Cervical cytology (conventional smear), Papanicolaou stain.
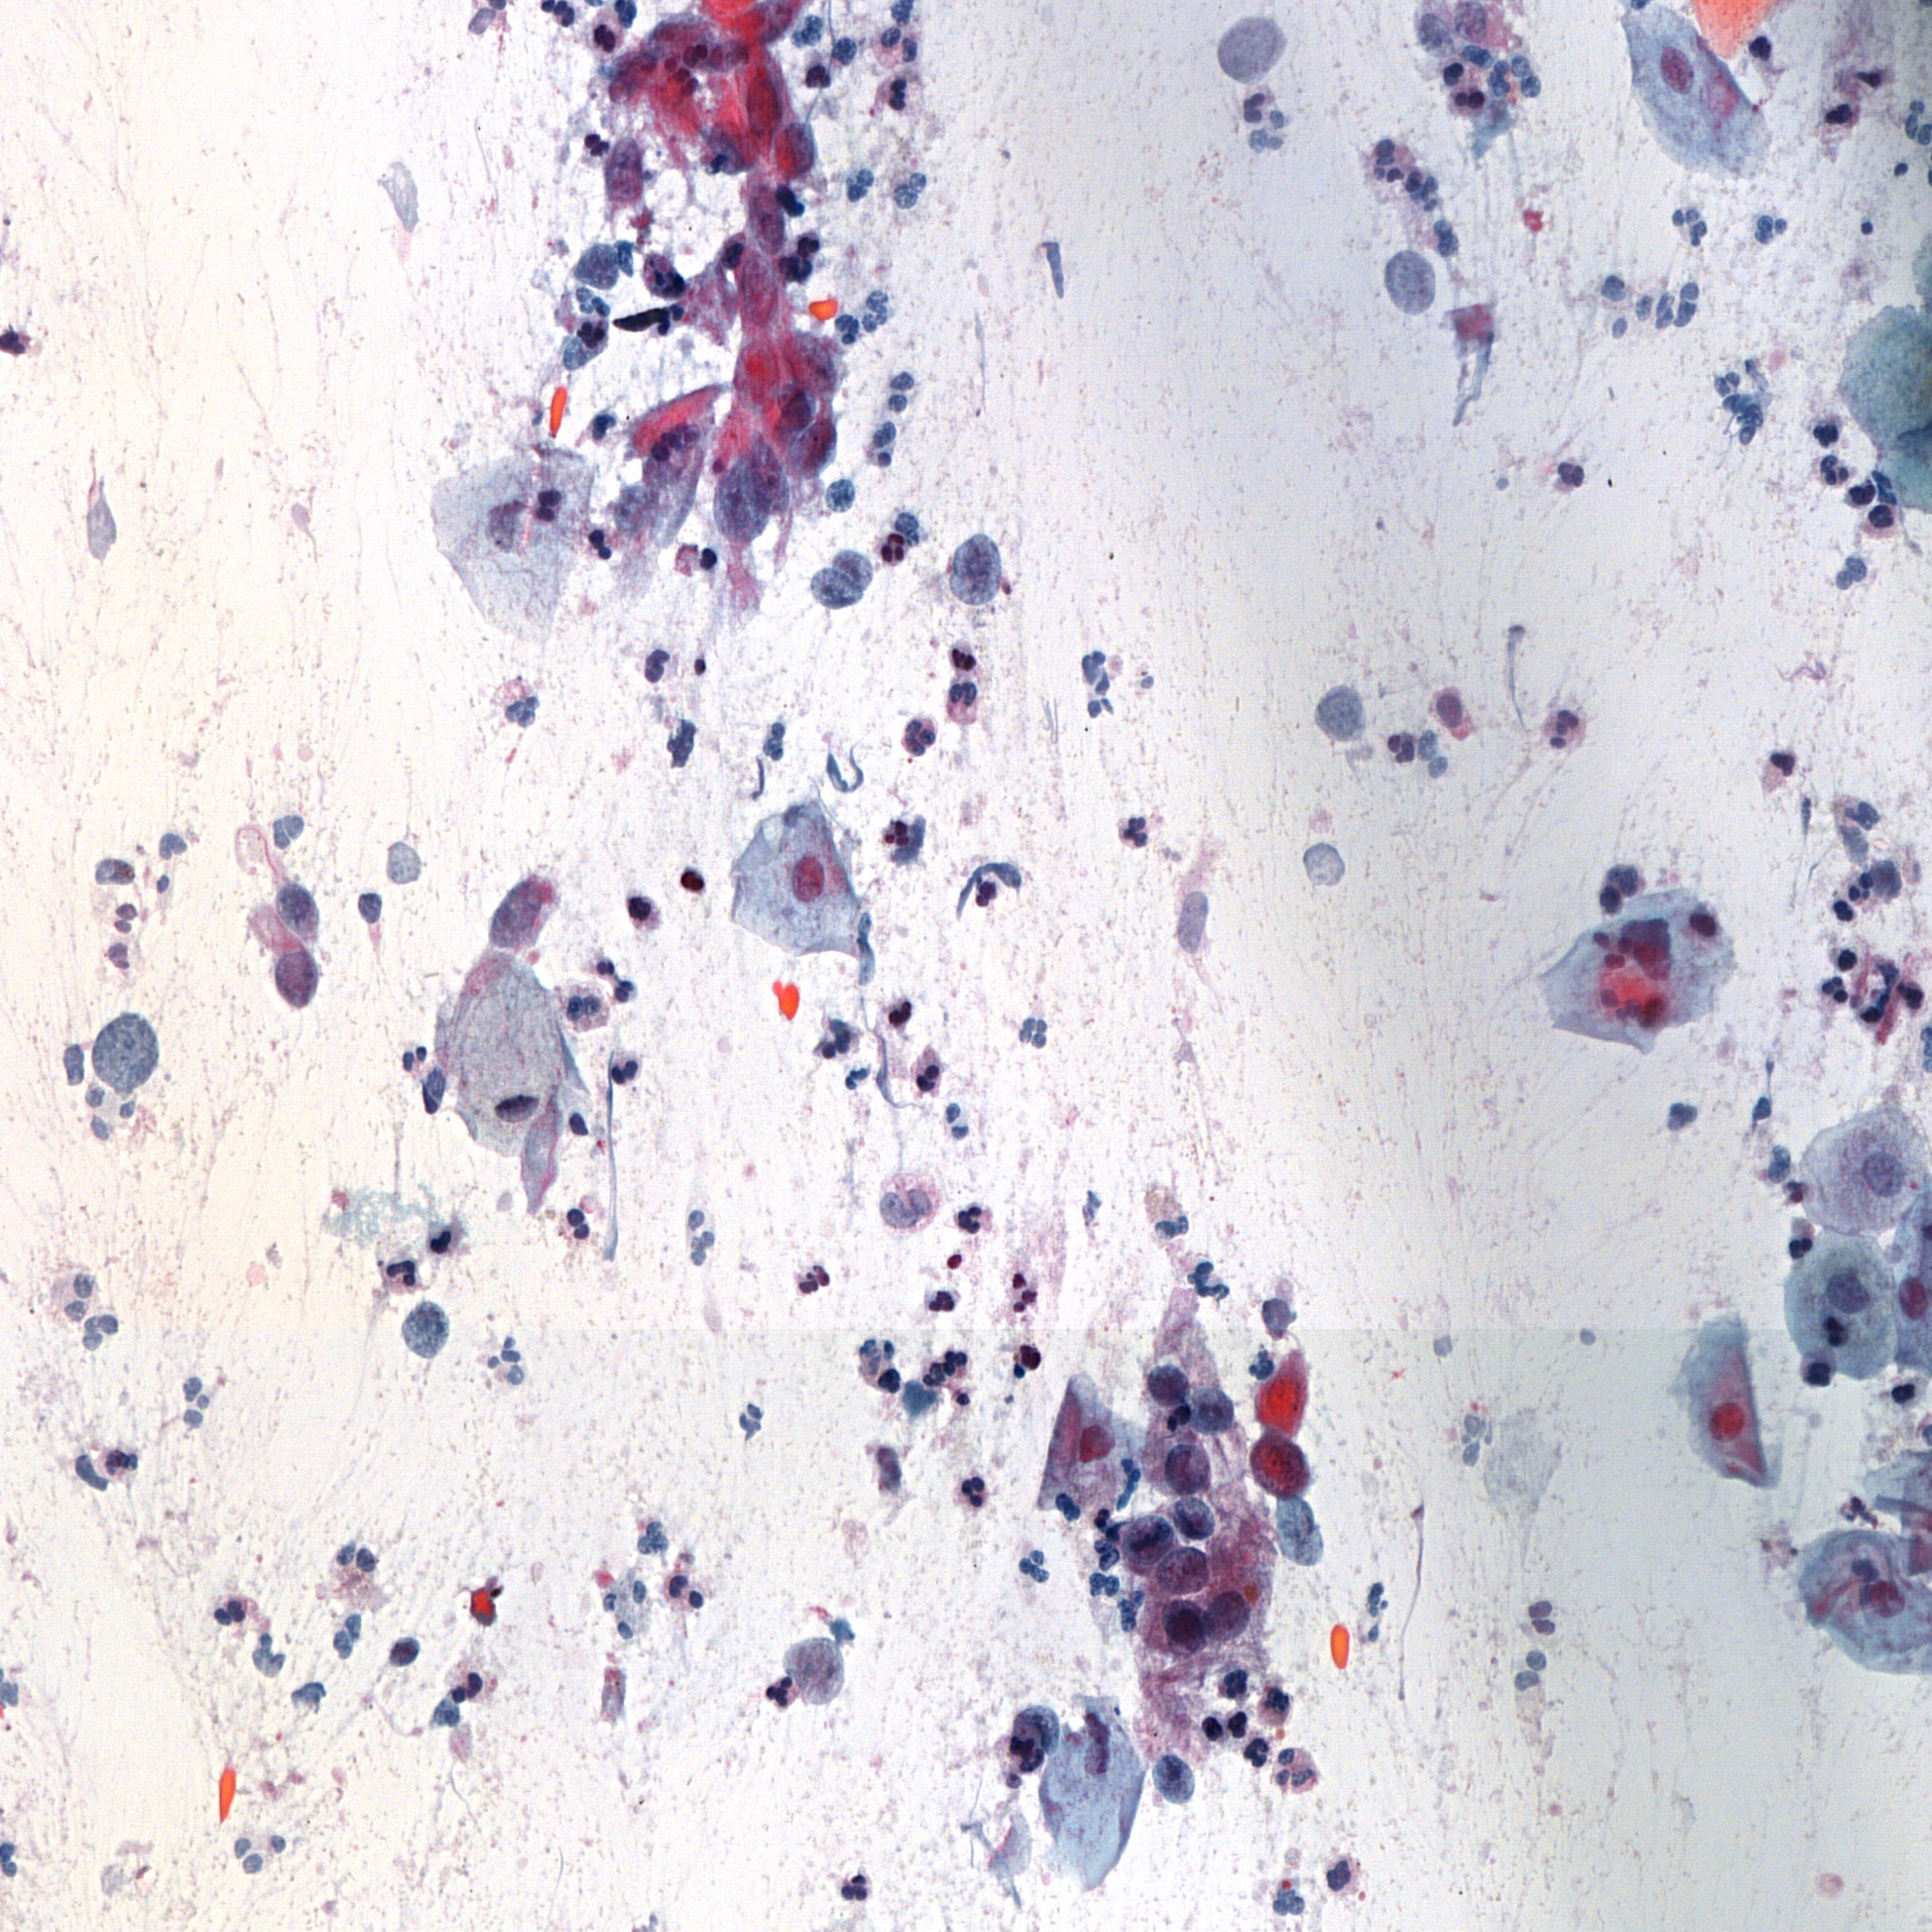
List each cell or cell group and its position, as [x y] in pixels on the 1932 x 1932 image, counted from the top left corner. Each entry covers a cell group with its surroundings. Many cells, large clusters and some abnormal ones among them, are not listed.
Abnormal epithelial cells: [749 15]
Normal, NILM: [1761 16]; [1689 91]; [799 882]; [1859 1299]; [1871 1608]